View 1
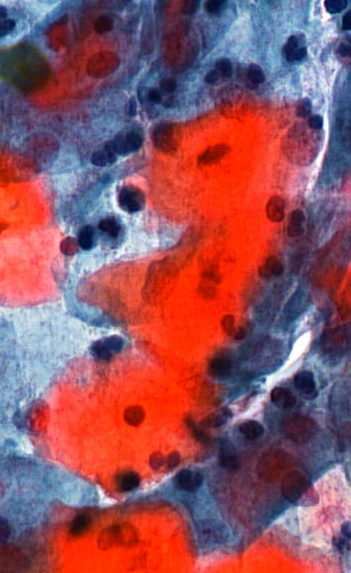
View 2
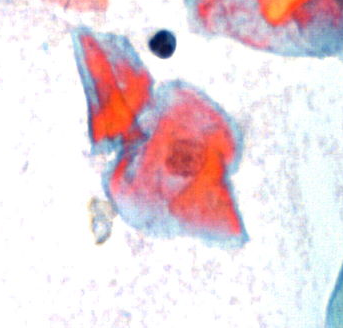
Conventional Pap smear, Papanicolaou stain, scanned with a 20x objective.
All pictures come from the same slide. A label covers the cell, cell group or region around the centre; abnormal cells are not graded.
View 1: negative for intraepithelial lesion or malignancy (NILM)
View 2: negative for intraepithelial lesion or malignancy (NILM)